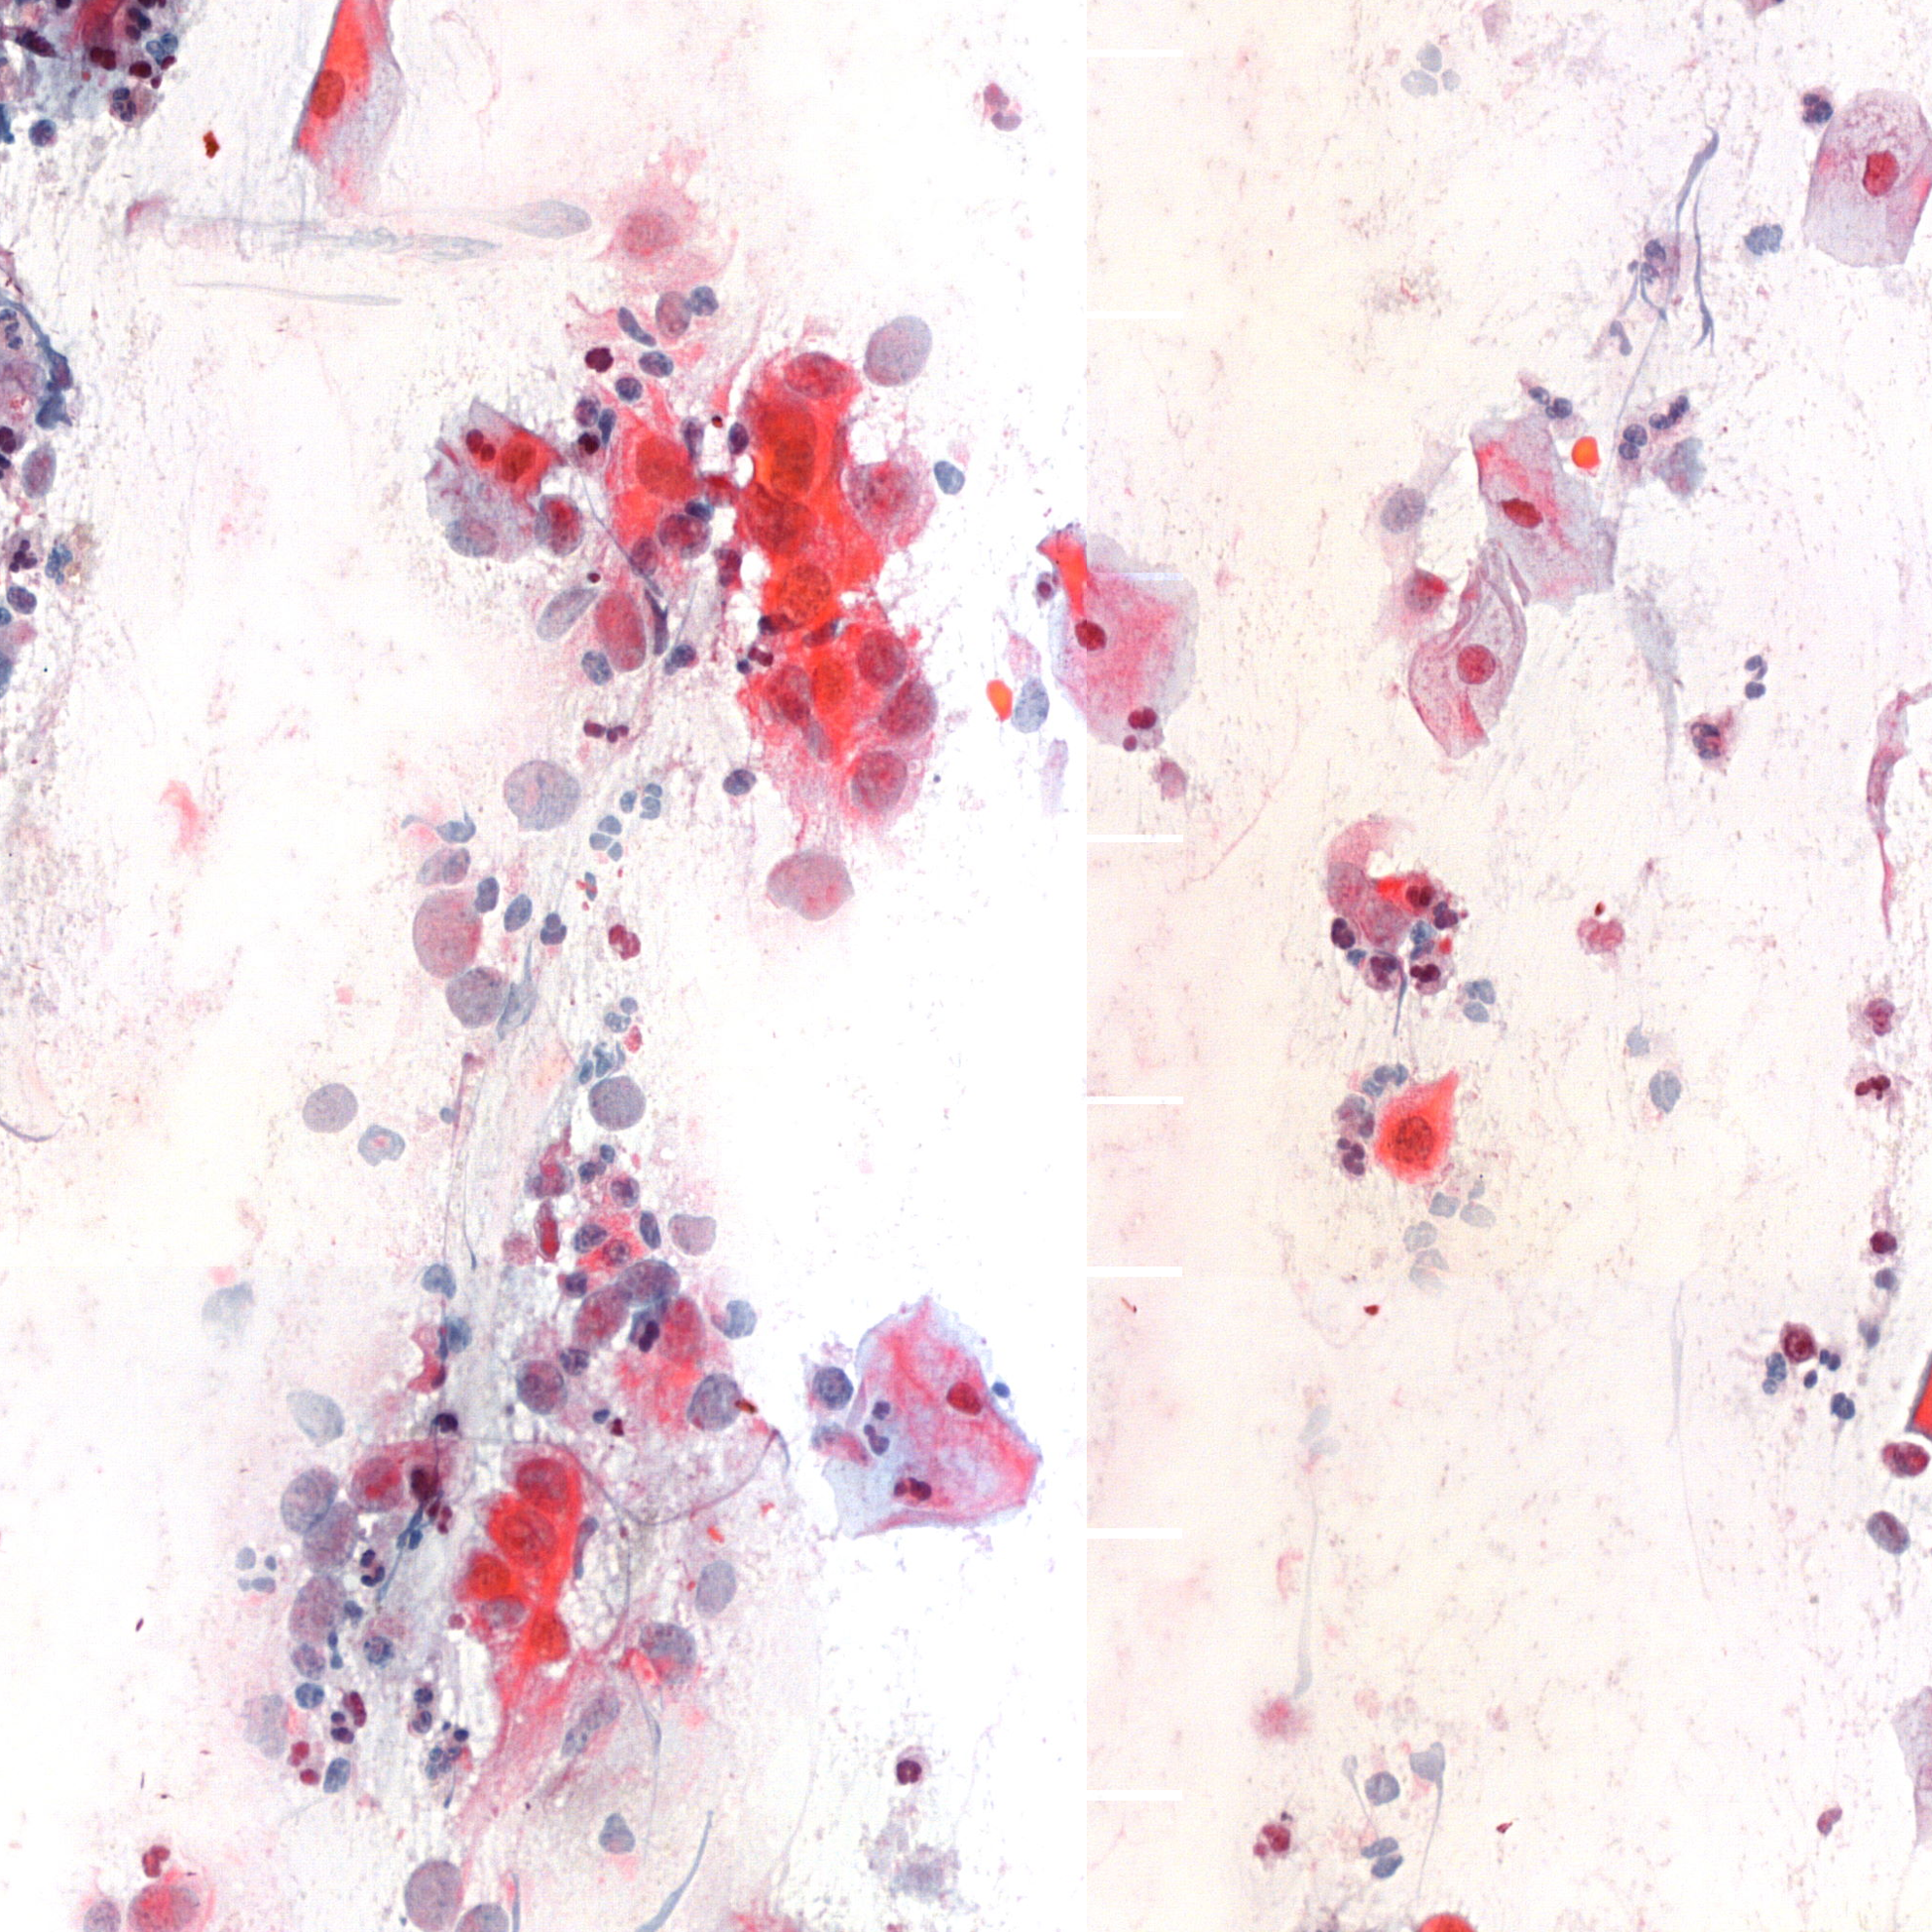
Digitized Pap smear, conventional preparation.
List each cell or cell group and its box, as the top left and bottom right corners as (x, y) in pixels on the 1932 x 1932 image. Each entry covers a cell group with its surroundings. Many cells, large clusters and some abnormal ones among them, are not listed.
1. Not suitable for evaluation: (0, 0), (186, 107)
2. Epithelial cell abnormality: (641, 275), (1026, 905)
3. Epithelial cell abnormality: (390, 1378), (693, 1736)